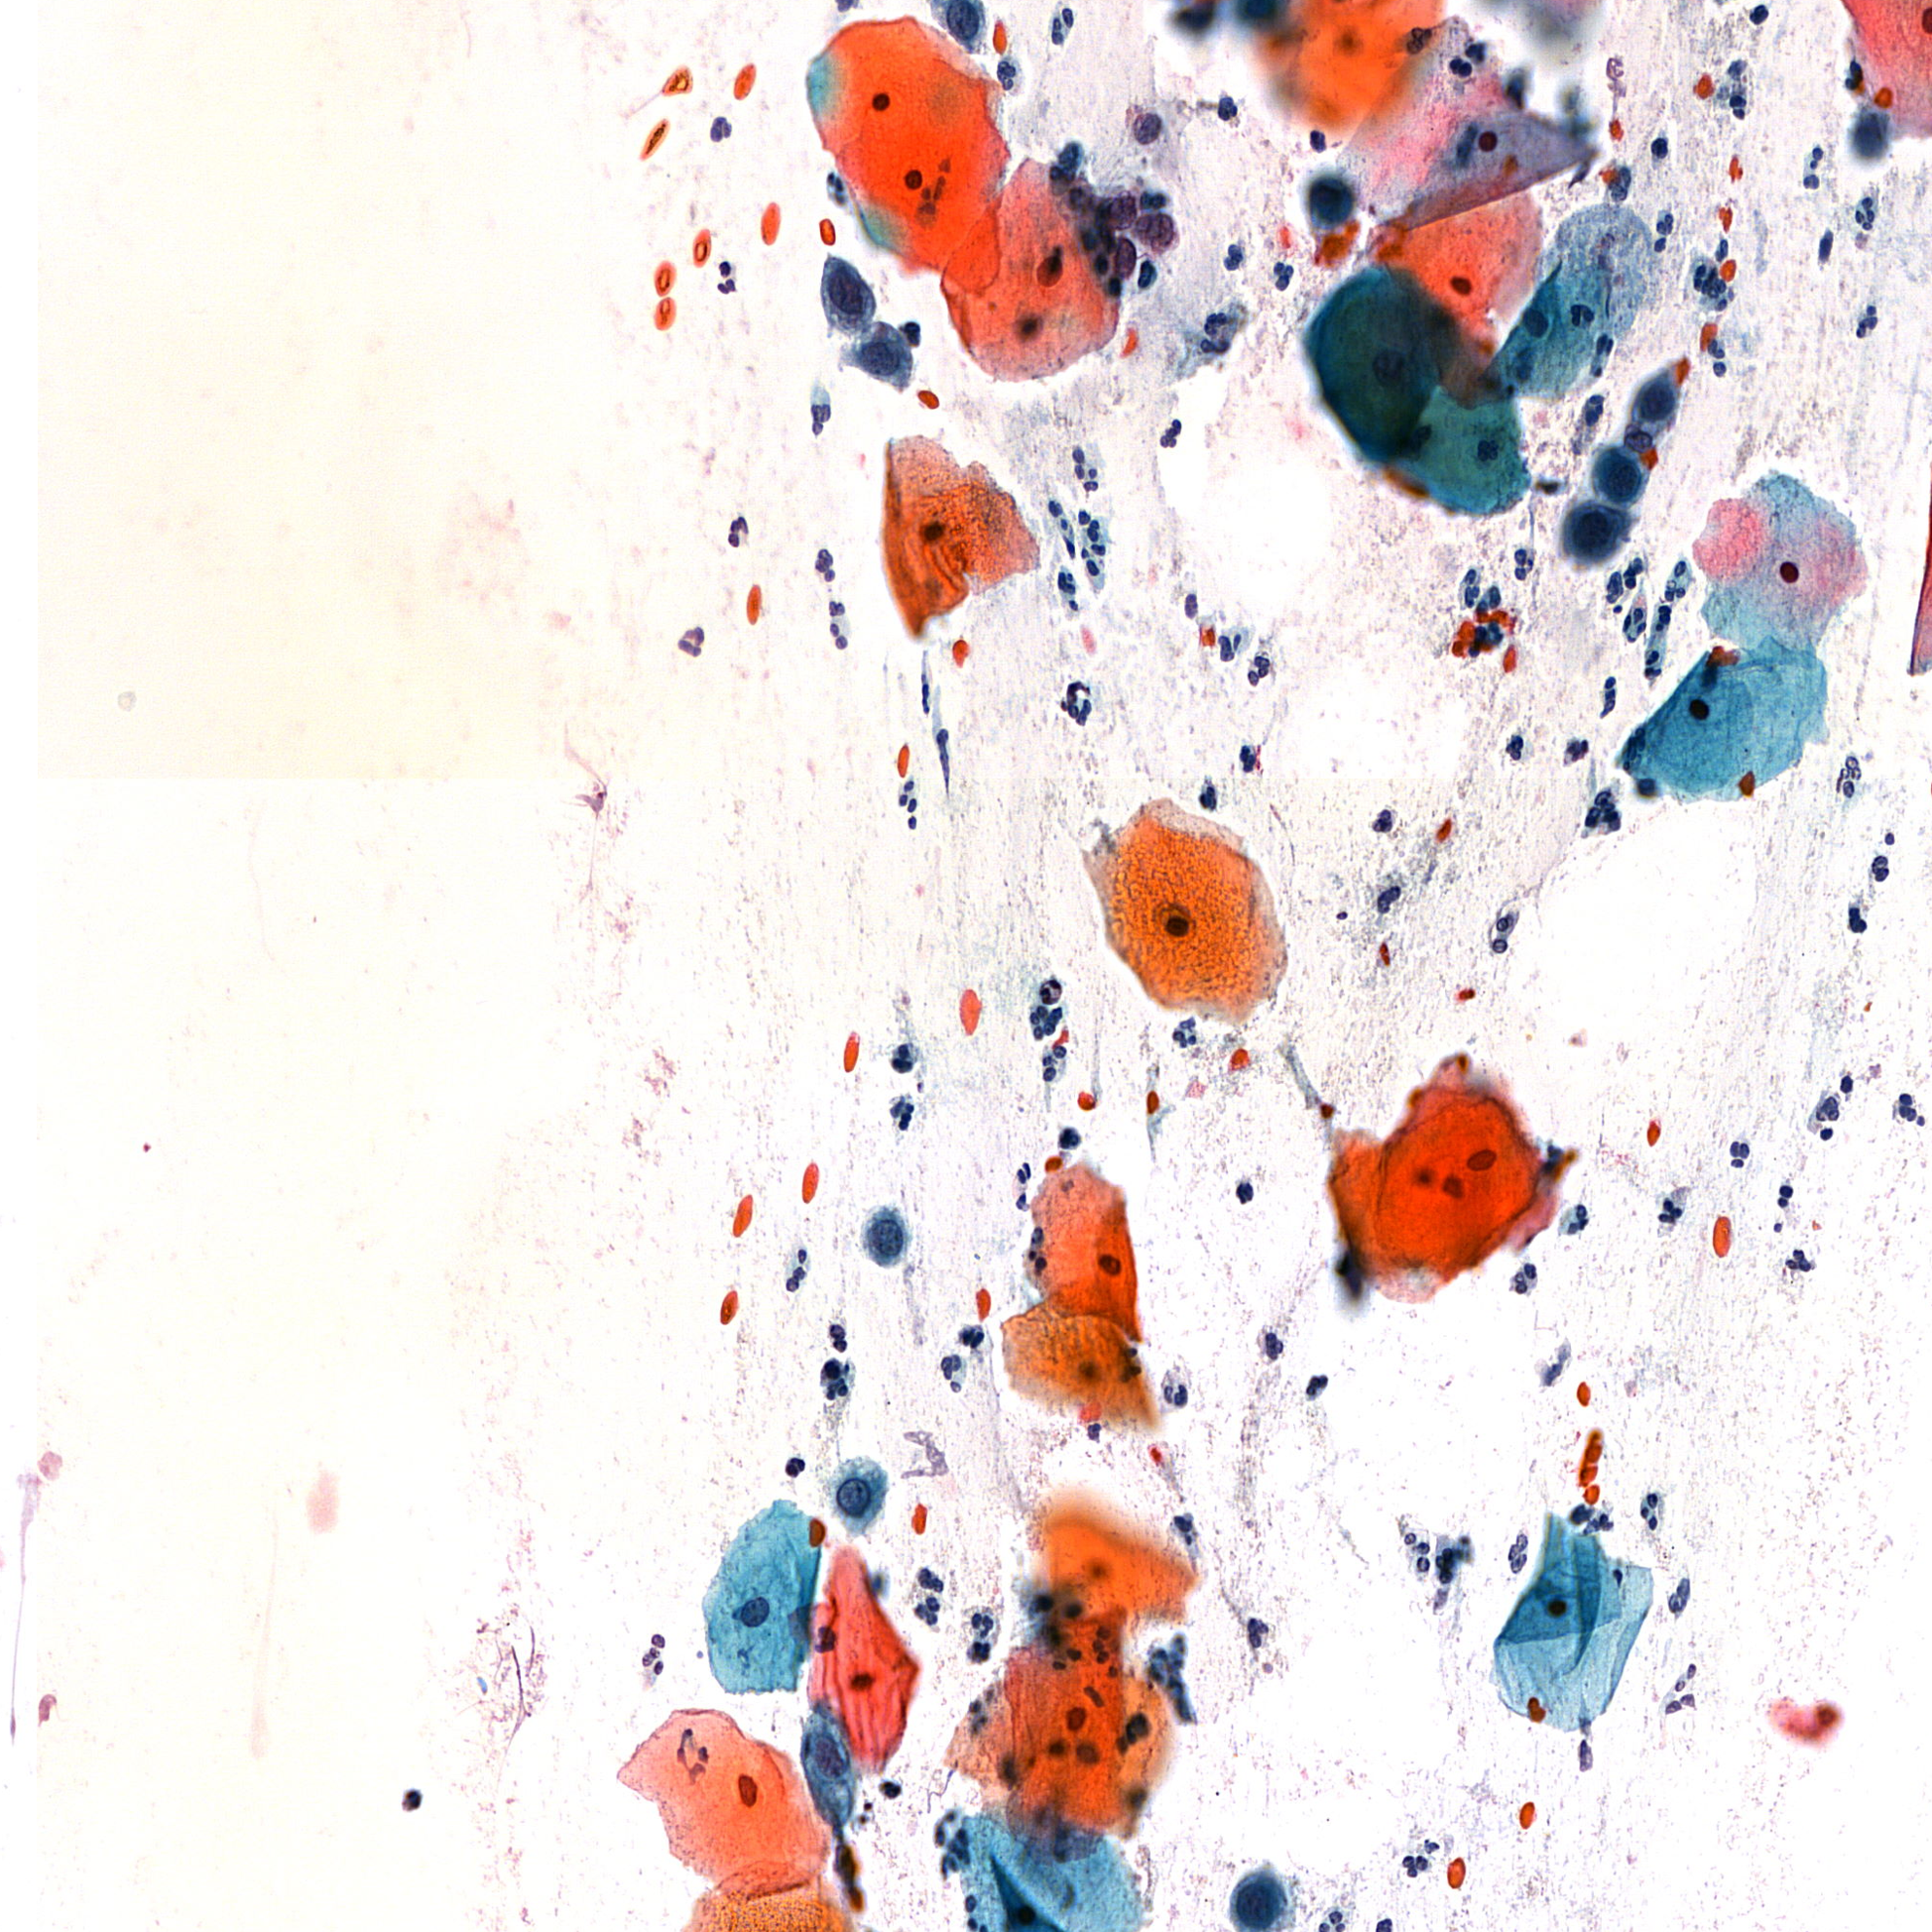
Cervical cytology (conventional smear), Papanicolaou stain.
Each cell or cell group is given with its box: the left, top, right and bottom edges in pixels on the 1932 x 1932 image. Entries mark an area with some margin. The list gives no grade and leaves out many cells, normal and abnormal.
- left=1470, top=403, right=1712, bottom=654: epithelial cell abnormality